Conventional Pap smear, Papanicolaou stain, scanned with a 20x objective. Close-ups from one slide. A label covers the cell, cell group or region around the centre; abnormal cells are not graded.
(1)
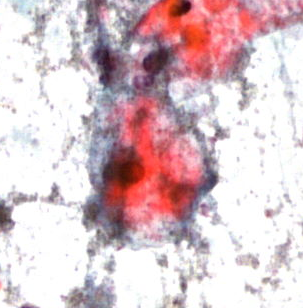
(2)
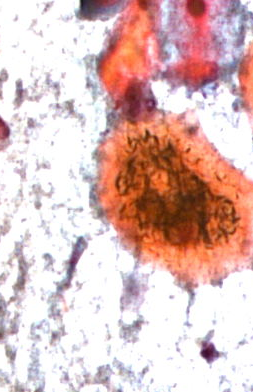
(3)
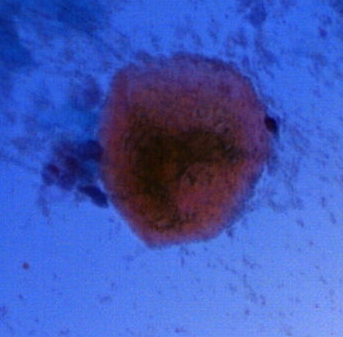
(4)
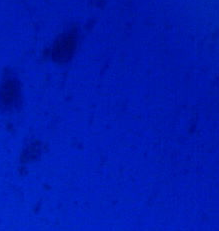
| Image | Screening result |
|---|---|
| 1 | not interpretable |
| 2 | not interpretable |
| 3 | not interpretable |
| 4 | not interpretable |